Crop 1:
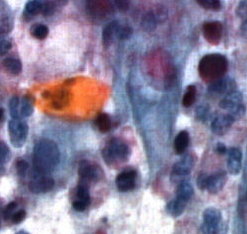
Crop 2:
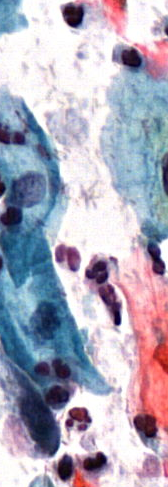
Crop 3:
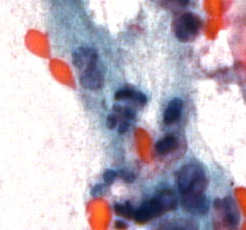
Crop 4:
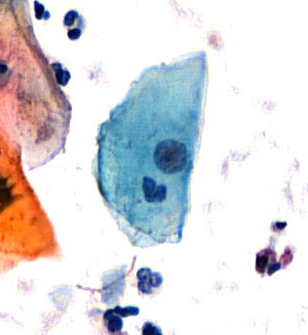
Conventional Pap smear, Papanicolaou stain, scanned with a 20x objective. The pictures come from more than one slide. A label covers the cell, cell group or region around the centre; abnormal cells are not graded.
Crop 1: not interpretable
Crop 2: negative for intraepithelial lesion or malignancy (NILM)
Crop 3: epithelial cell abnormality
Crop 4: negative for intraepithelial lesion or malignancy (NILM)